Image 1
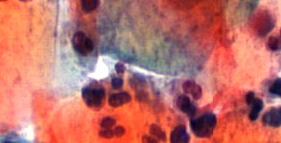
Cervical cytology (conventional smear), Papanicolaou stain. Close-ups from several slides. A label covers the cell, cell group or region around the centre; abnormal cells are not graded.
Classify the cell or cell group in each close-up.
Classified as not interpretable.
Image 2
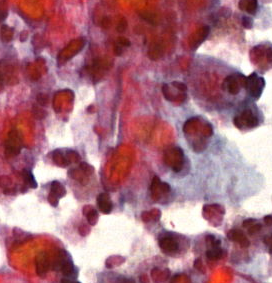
Classified as not interpretable.
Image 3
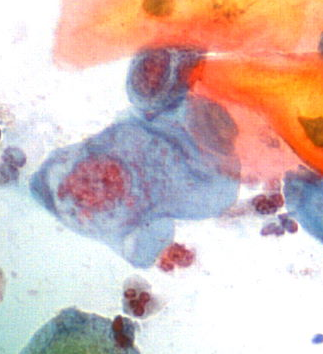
Epithelial cell abnormality.
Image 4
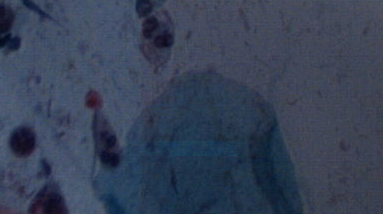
Not interpretable.
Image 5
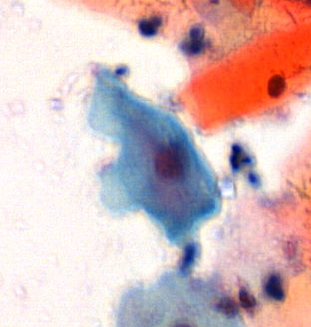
Classified as not interpretable.
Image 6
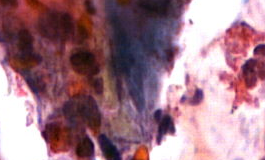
Read as not interpretable.
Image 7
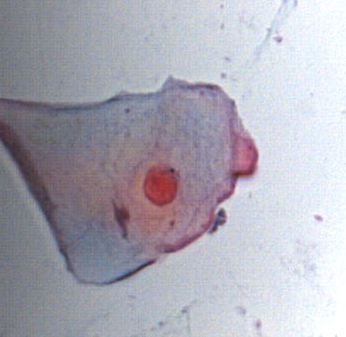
Read as normal, NILM.
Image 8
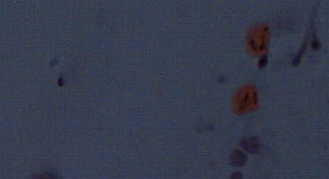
Read as not interpretable.